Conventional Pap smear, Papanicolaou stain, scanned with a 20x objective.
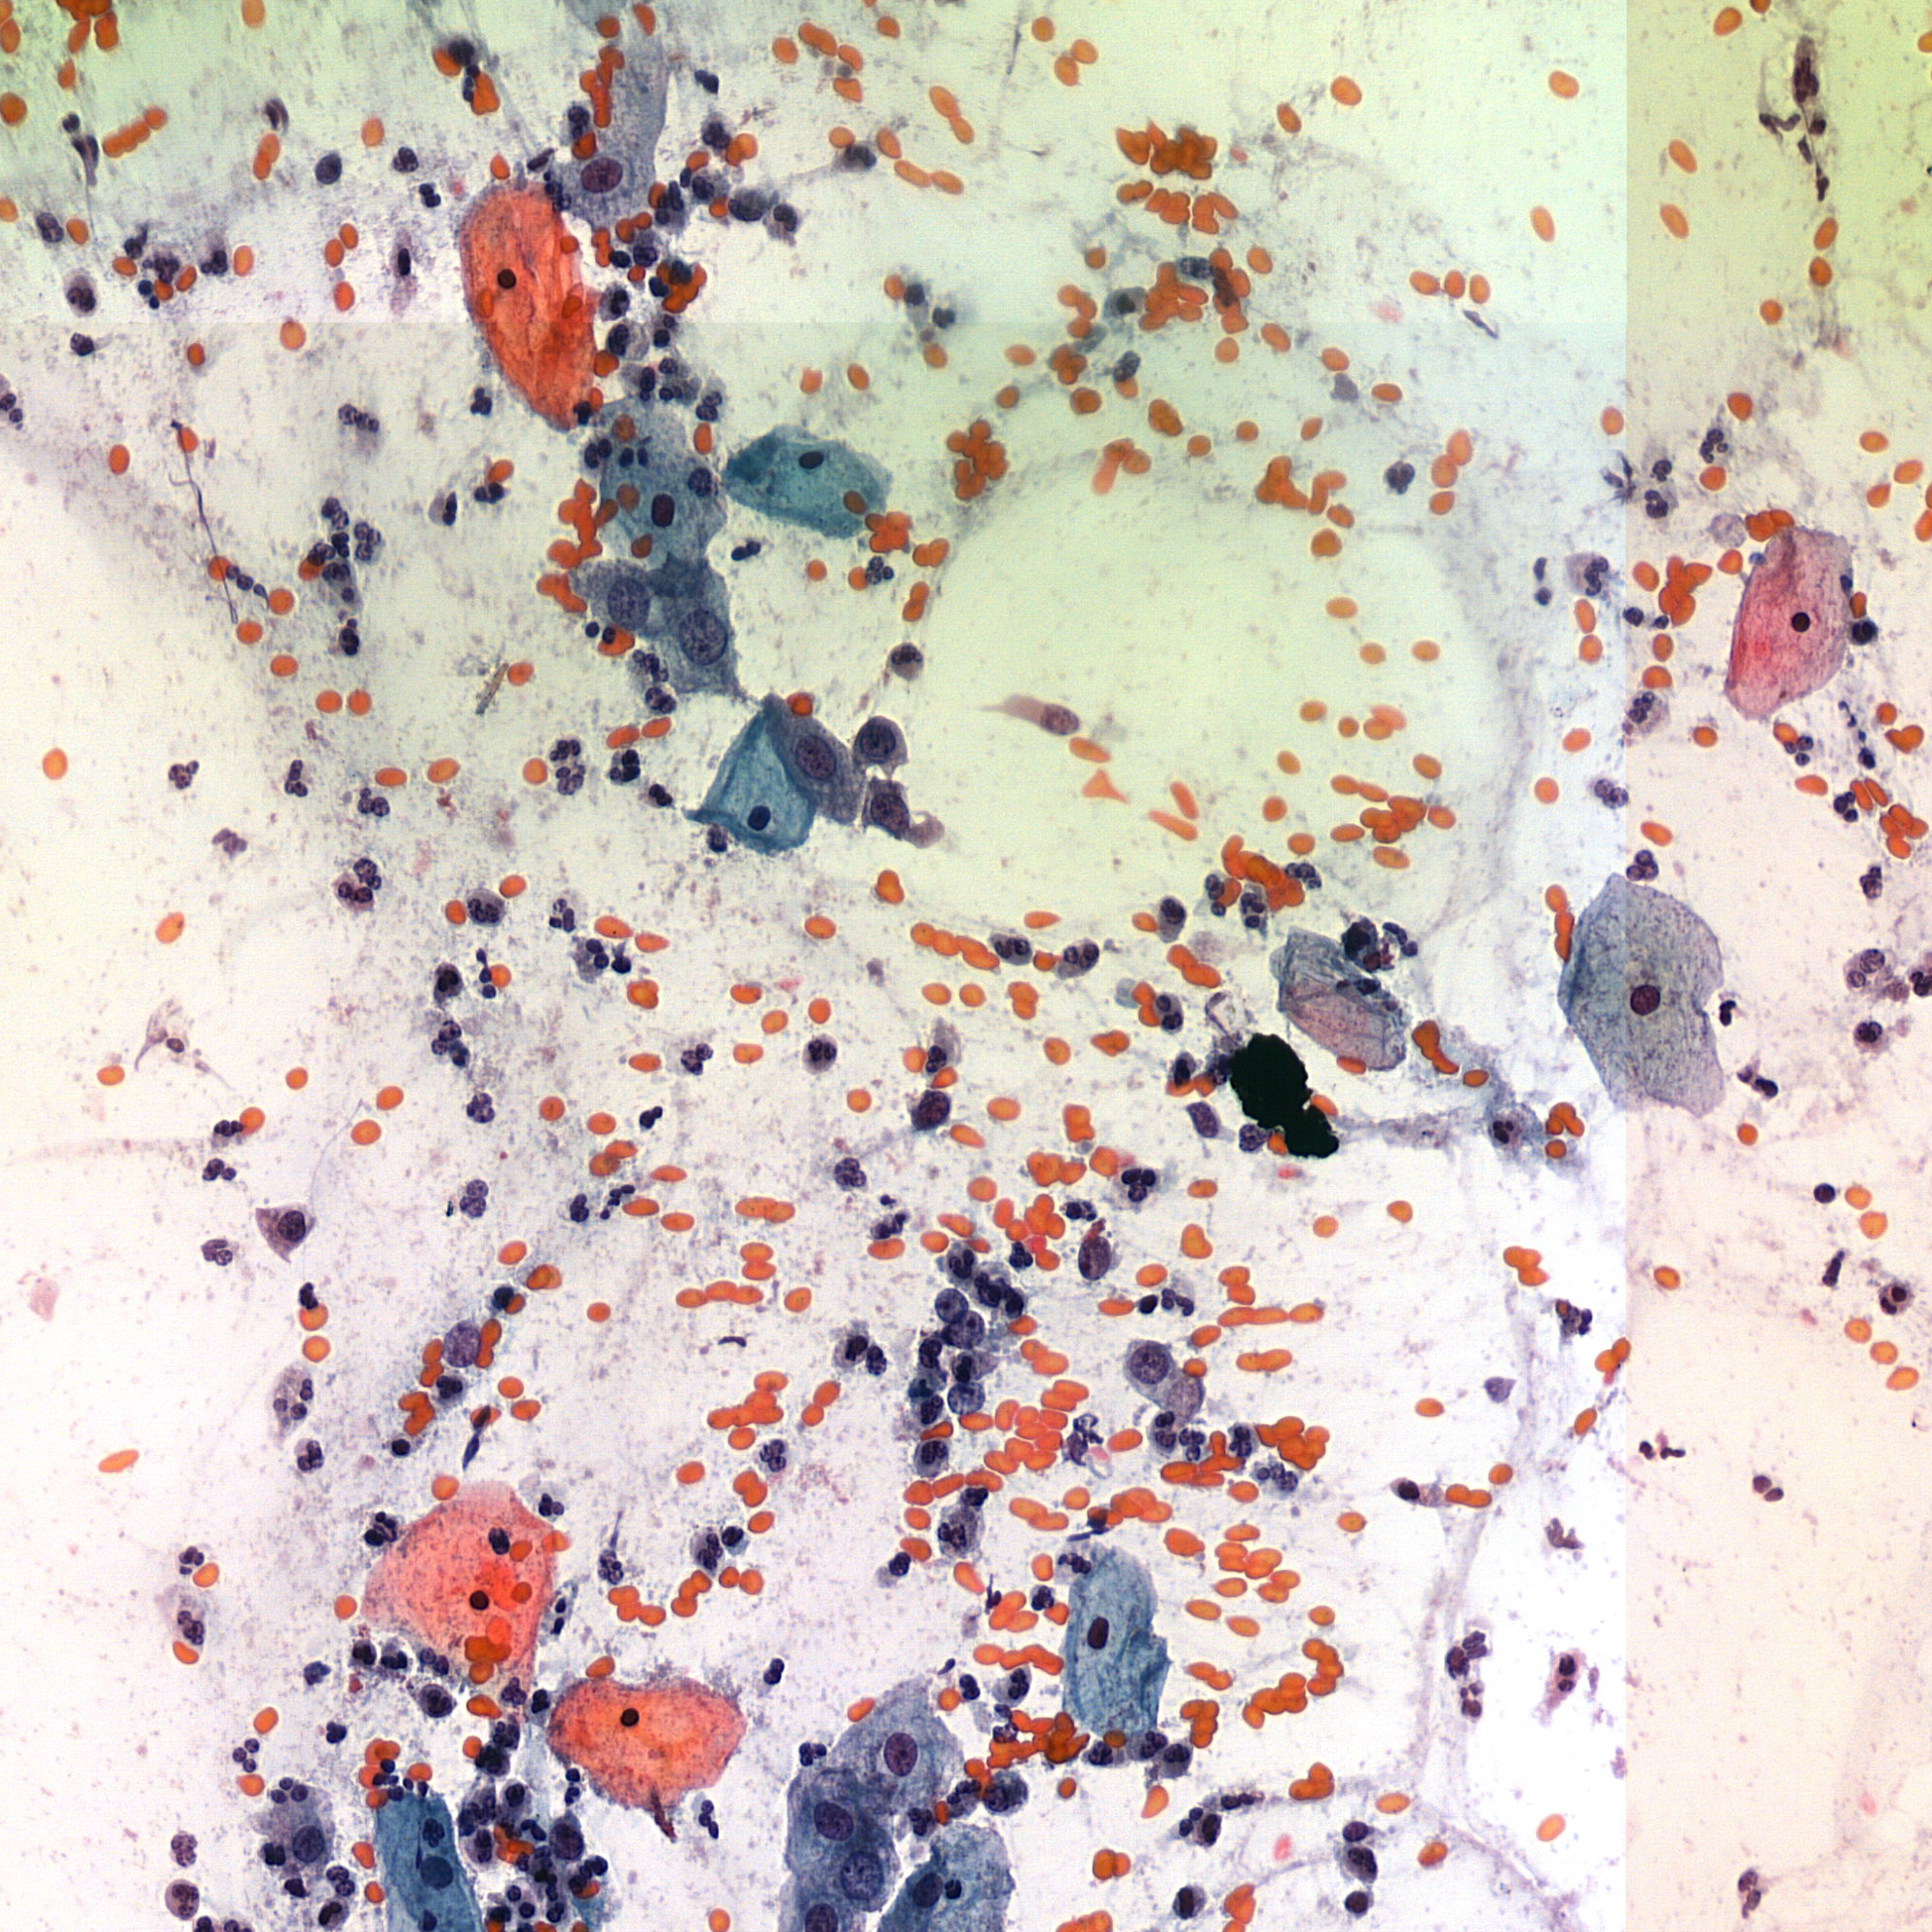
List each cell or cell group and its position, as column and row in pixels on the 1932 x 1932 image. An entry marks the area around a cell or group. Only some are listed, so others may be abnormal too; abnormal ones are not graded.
Normal, NILM at column 1816, row 599
Abnormal cells (epithelial cell abnormality) at column 701, row 662
Not interpretable at column 1230, row 1056
Normal, NILM at column 471, row 1577
Normal, NILM at column 1113, row 1632
Normal, NILM at column 644, row 1750
Abnormal cells (epithelial cell abnormality) at column 866, row 1765
Normal, NILM at column 299, row 1853
Normal, NILM at column 425, row 1855